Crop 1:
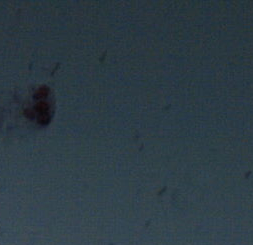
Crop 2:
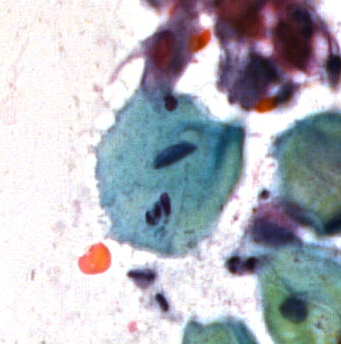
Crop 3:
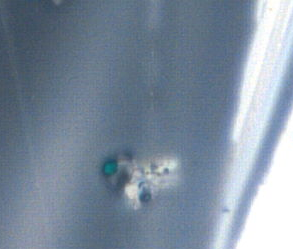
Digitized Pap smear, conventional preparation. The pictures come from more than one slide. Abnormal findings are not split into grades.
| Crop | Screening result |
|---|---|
| 1 | not suitable for evaluation |
| 2 | negative for intraepithelial lesion or malignancy (NILM) |
| 3 | not suitable for evaluation |